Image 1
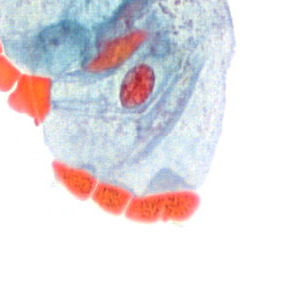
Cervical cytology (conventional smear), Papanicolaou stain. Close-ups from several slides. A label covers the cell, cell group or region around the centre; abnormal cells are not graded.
Interpretation: negative for intraepithelial lesion or malignancy (NILM).
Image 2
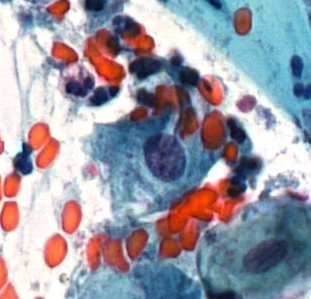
Interpretation: abnormal epithelial cells.